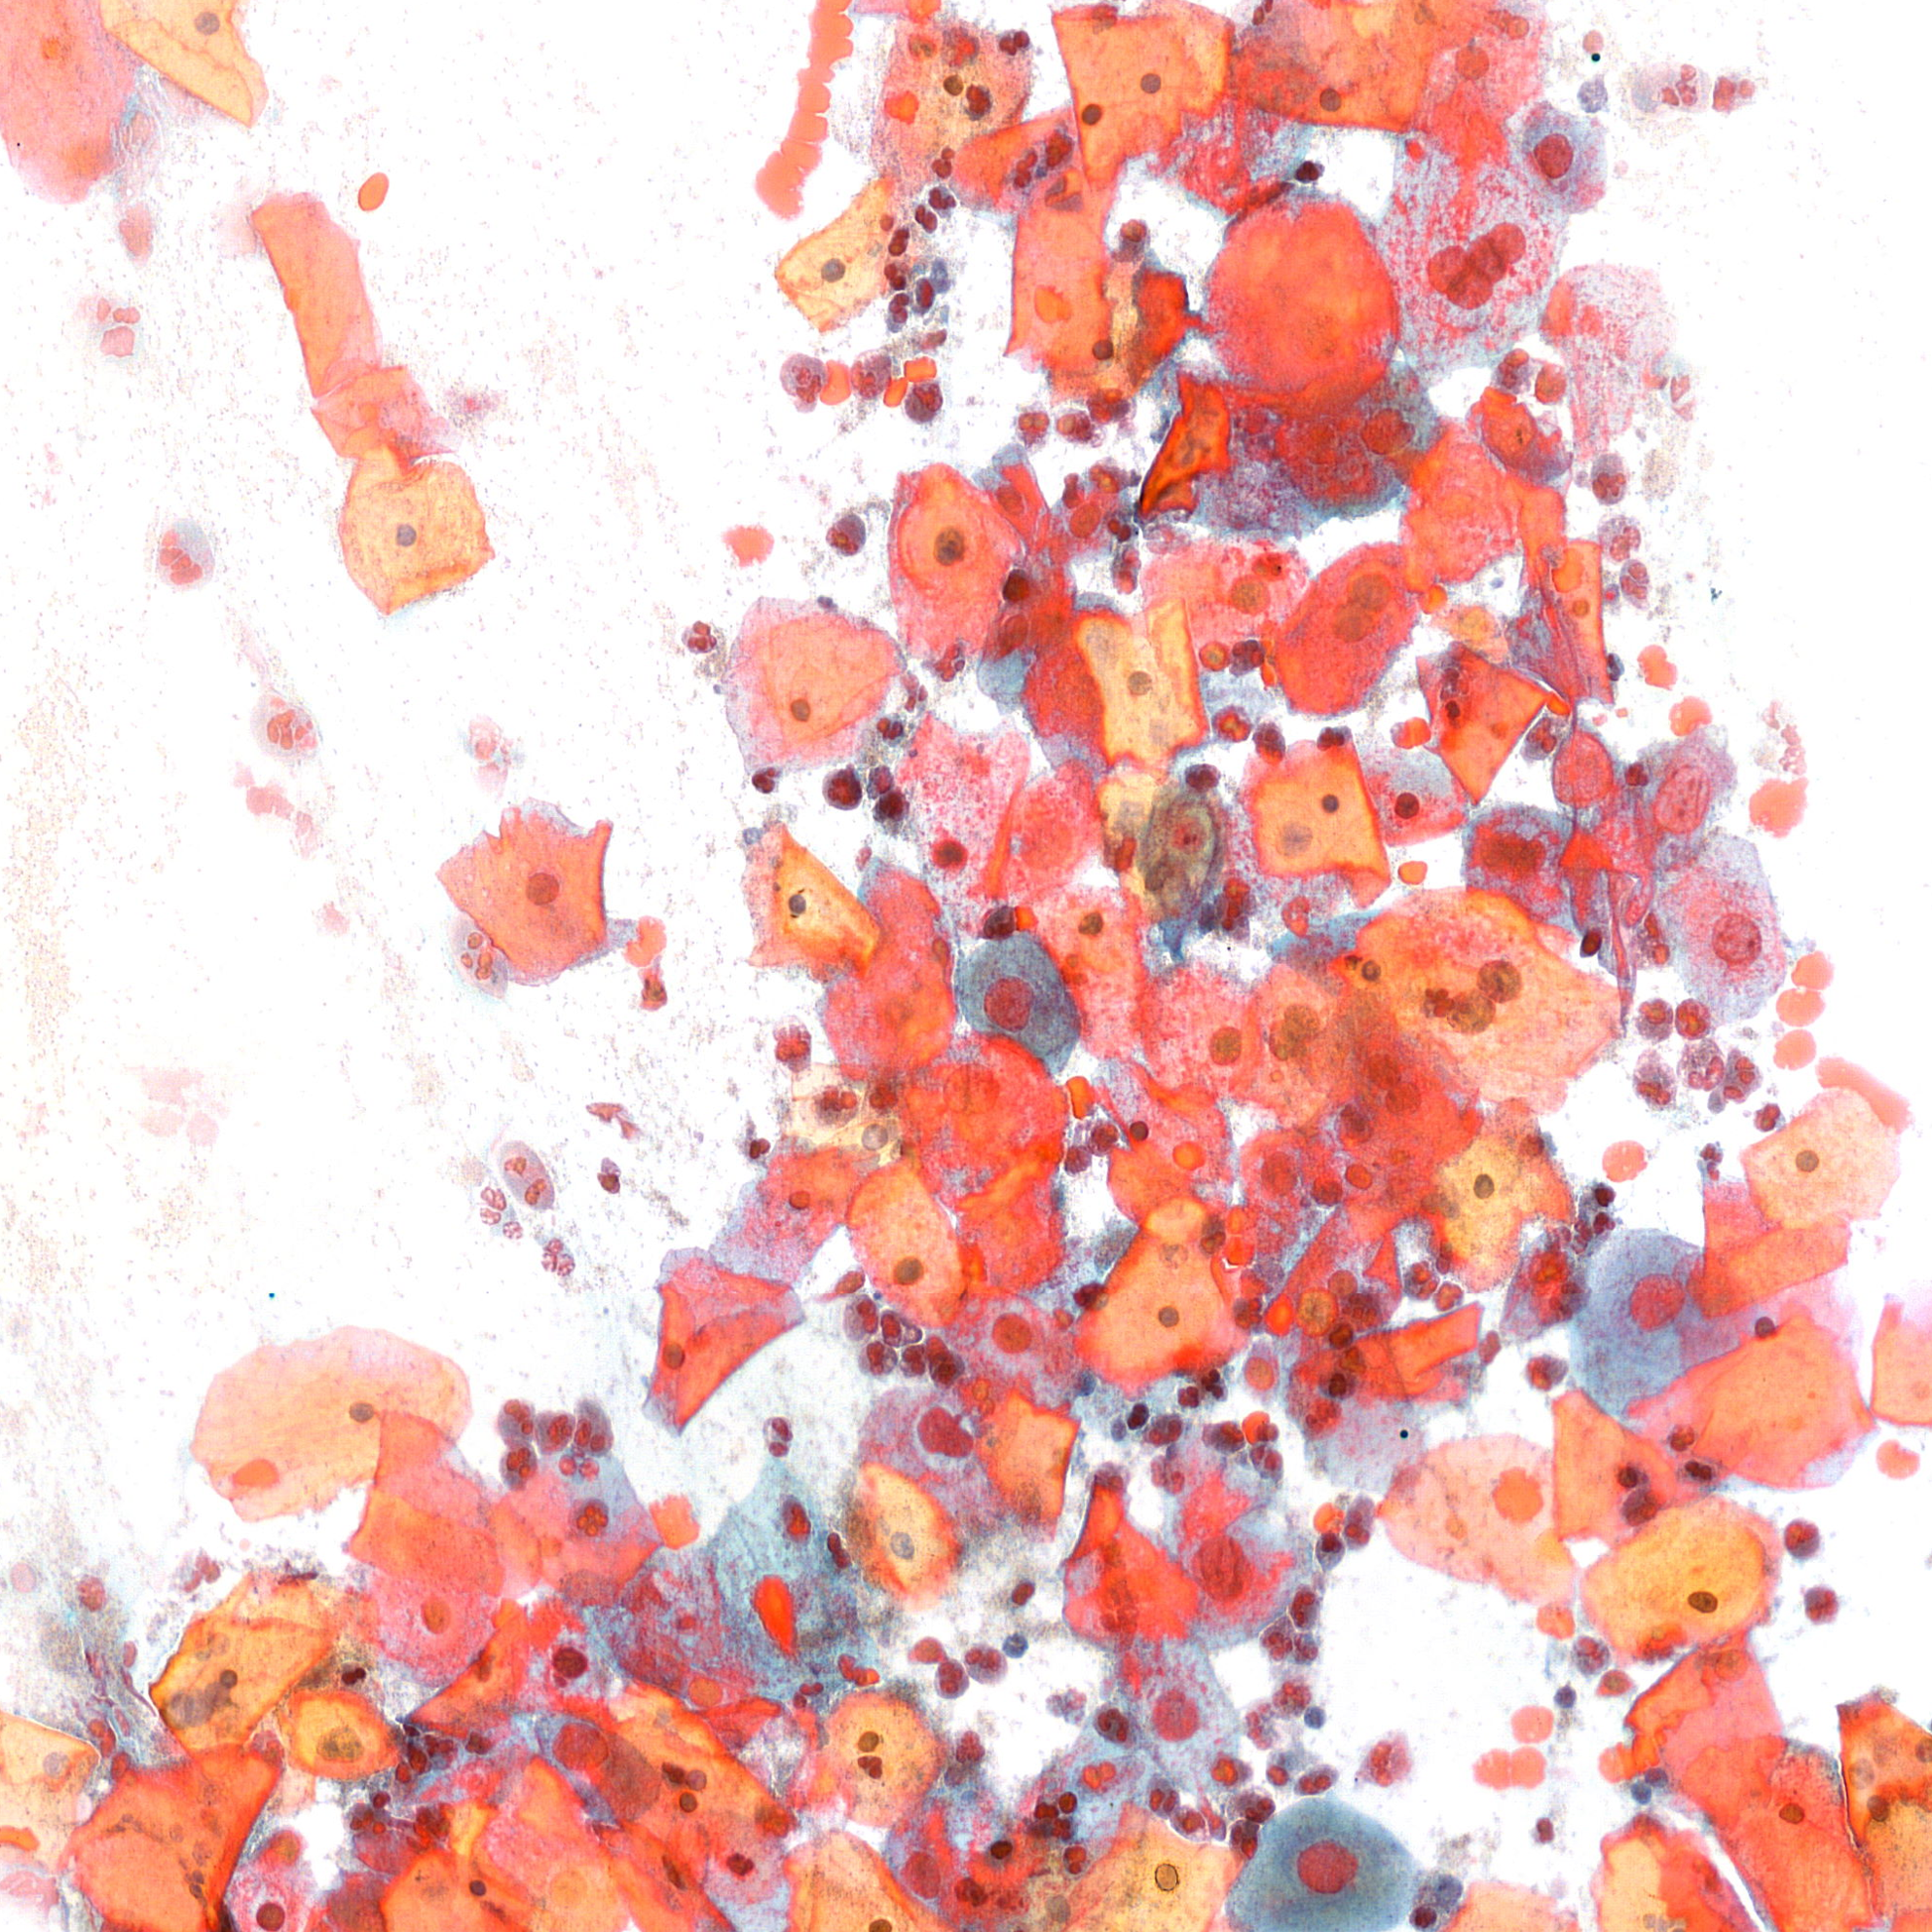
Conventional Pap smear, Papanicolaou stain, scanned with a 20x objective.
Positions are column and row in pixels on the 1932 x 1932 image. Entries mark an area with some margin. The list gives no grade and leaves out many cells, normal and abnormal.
- column 874, row 244: normal, NILM
- column 1017, row 615: normal, NILM
- column 1286, row 630: normal, NILM
- column 813, row 692: normal, NILM
- column 533, row 904: normal, NILM
- column 1906, row 1382: not interpretable
- column 334, row 1421: normal, NILM
- column 190, row 1812: normal, NILM
- column 703, row 1918: not interpretable